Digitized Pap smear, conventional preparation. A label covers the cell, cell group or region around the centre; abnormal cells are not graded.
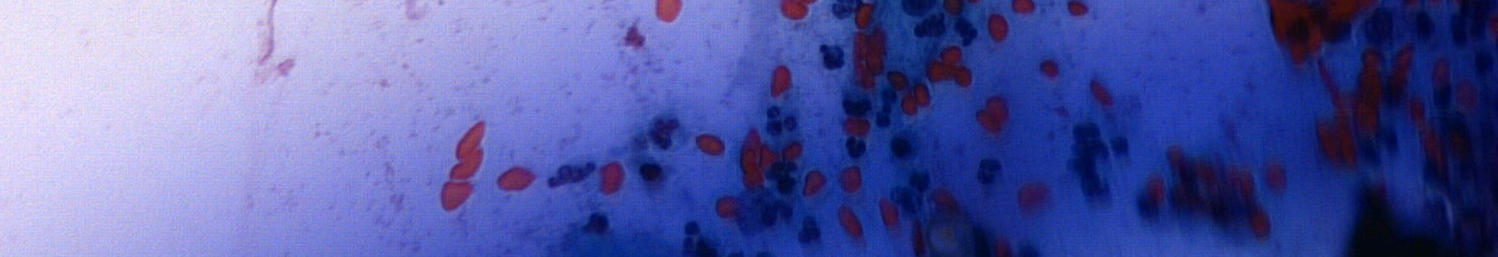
{"screening_result": "not interpretable"}